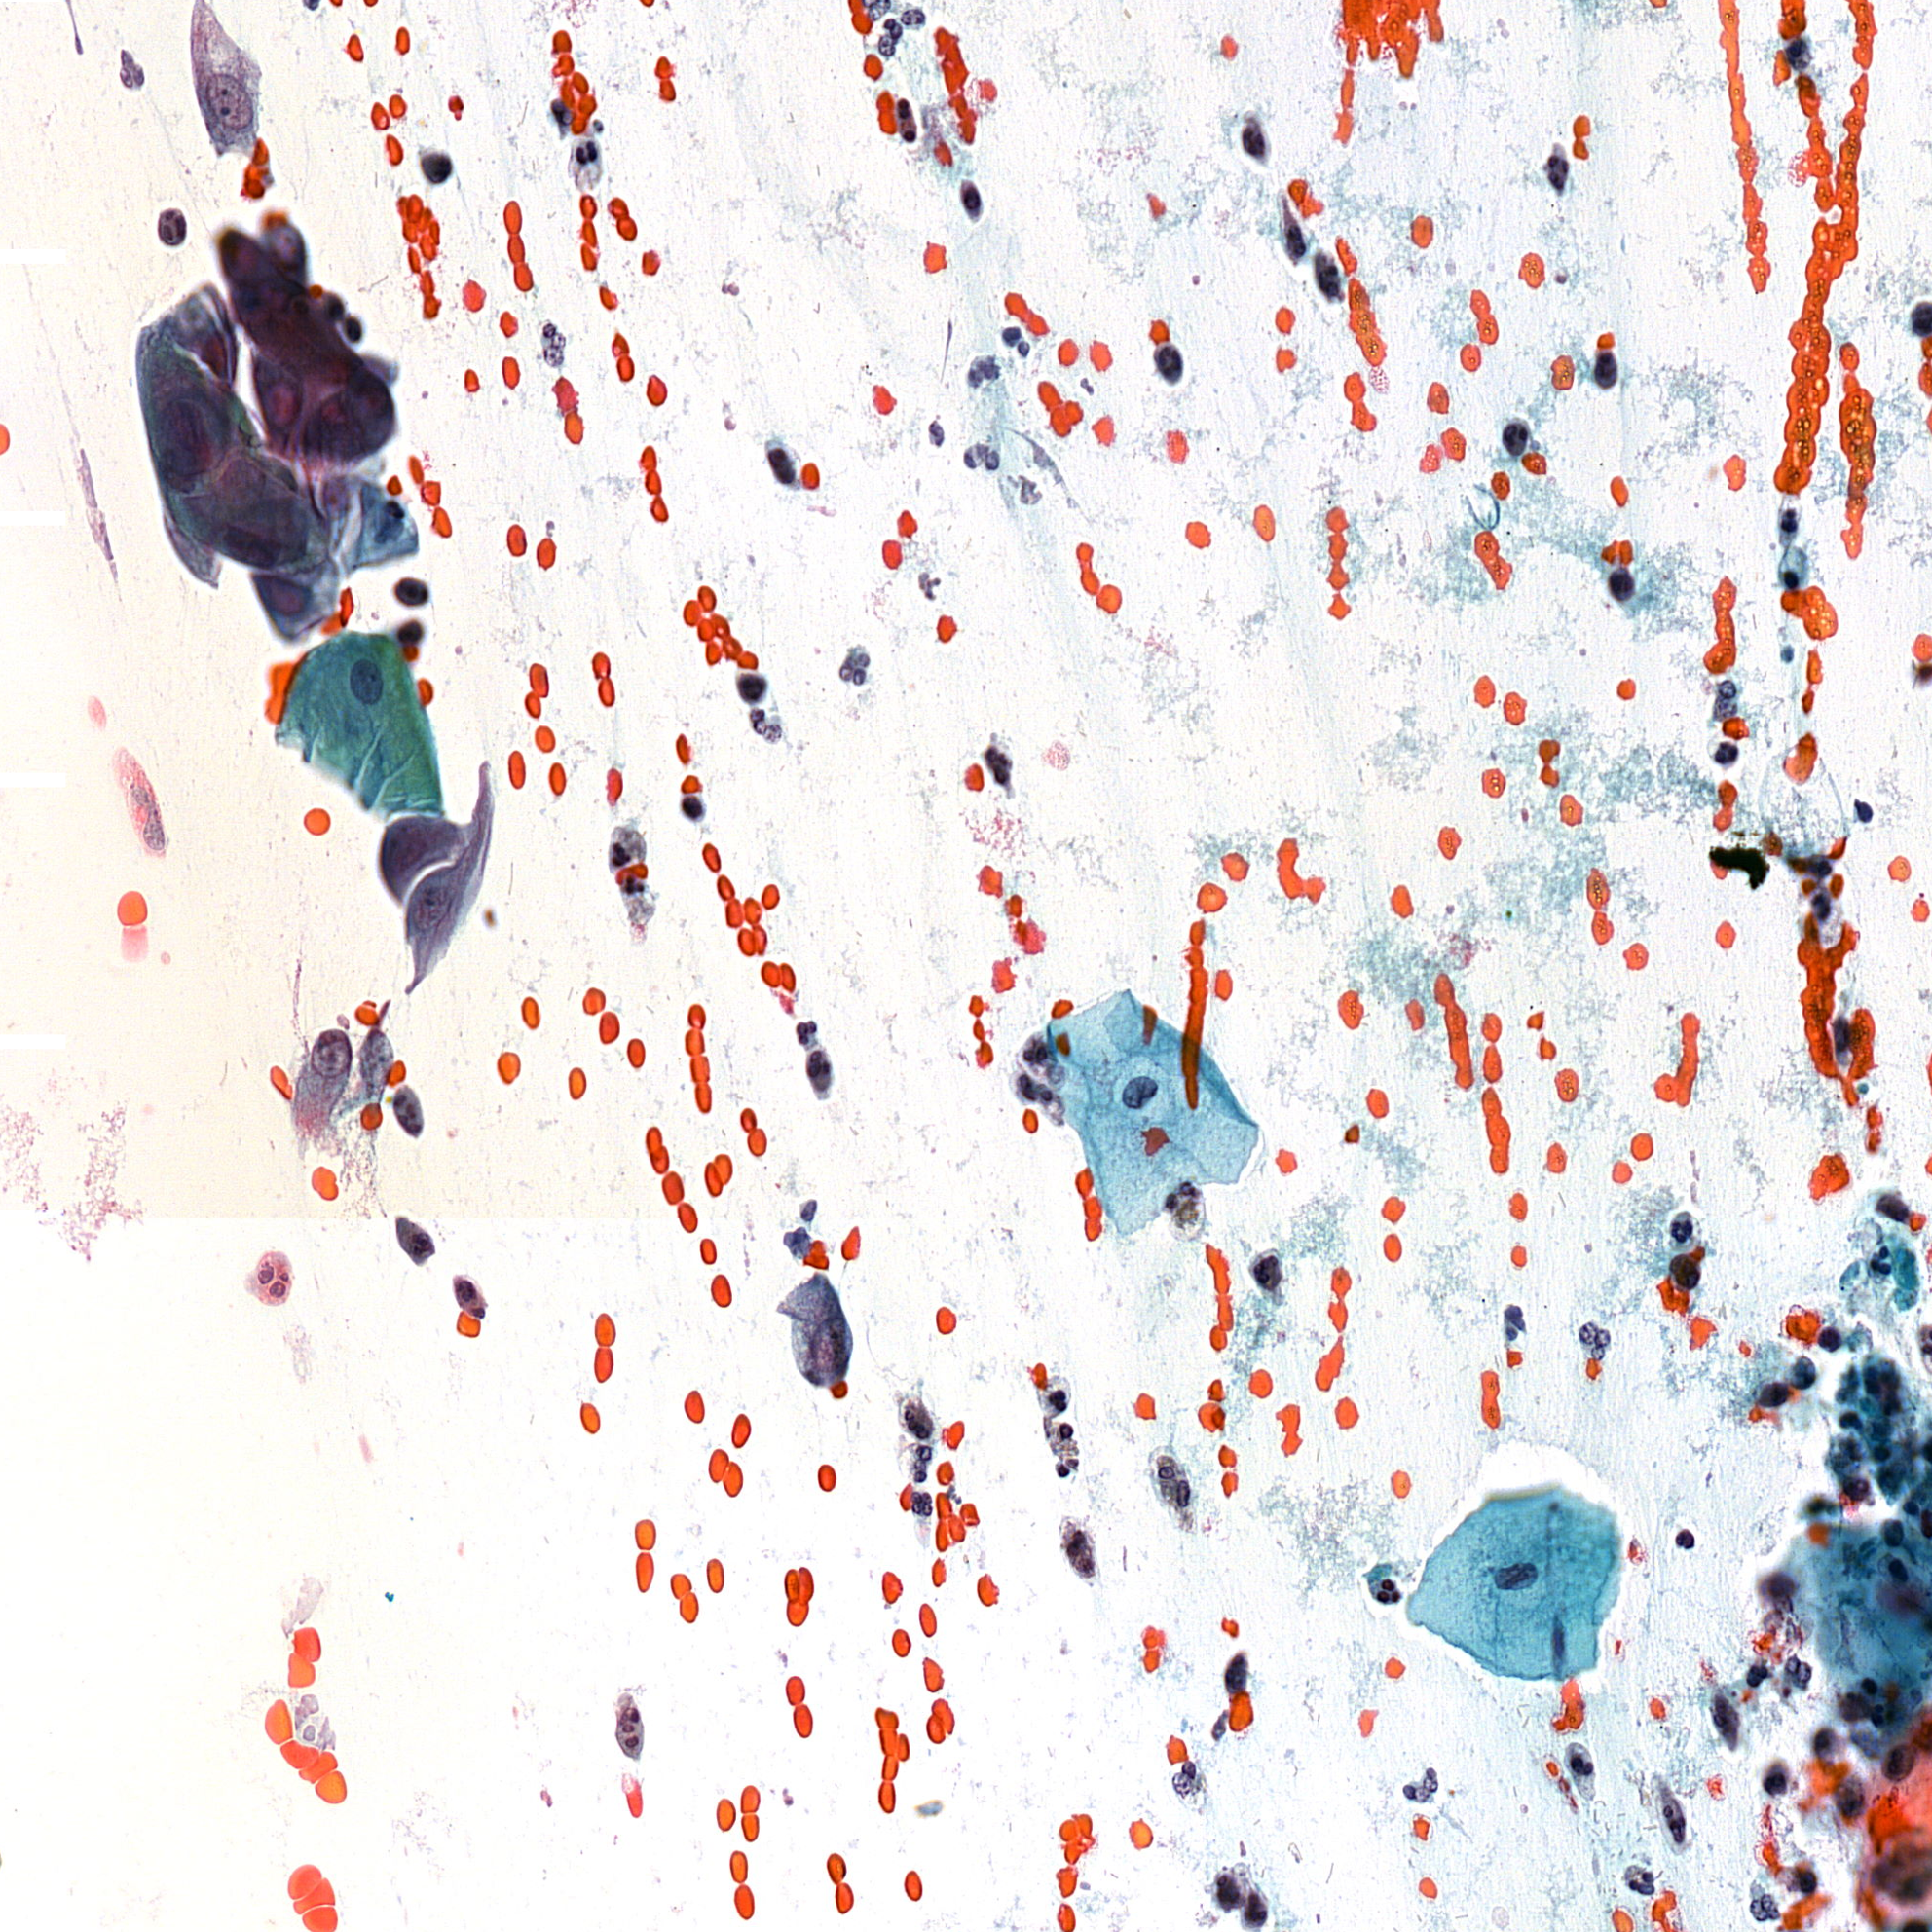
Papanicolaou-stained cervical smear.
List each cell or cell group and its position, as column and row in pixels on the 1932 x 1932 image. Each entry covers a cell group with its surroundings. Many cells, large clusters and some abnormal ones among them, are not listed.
1. Abnormal cells (epithelial cell abnormality): column 325, row 531
2. Negative for intraepithelial lesion or malignancy (NILM): column 358, row 724
3. Negative for intraepithelial lesion or malignancy (NILM): column 1140, row 1105
4. Negative for intraepithelial lesion or malignancy (NILM): column 1513, row 1587